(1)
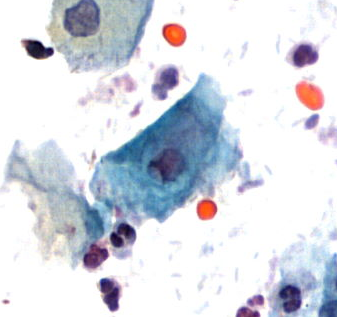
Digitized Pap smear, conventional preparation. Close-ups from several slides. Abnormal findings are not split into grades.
Screening result: no epithelial abnormality (NILM)
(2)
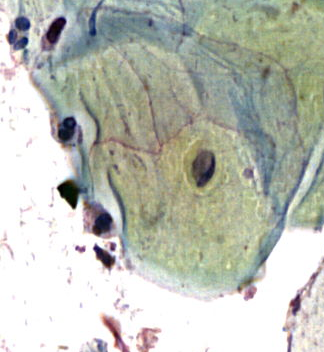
Screening result: no epithelial abnormality (NILM)